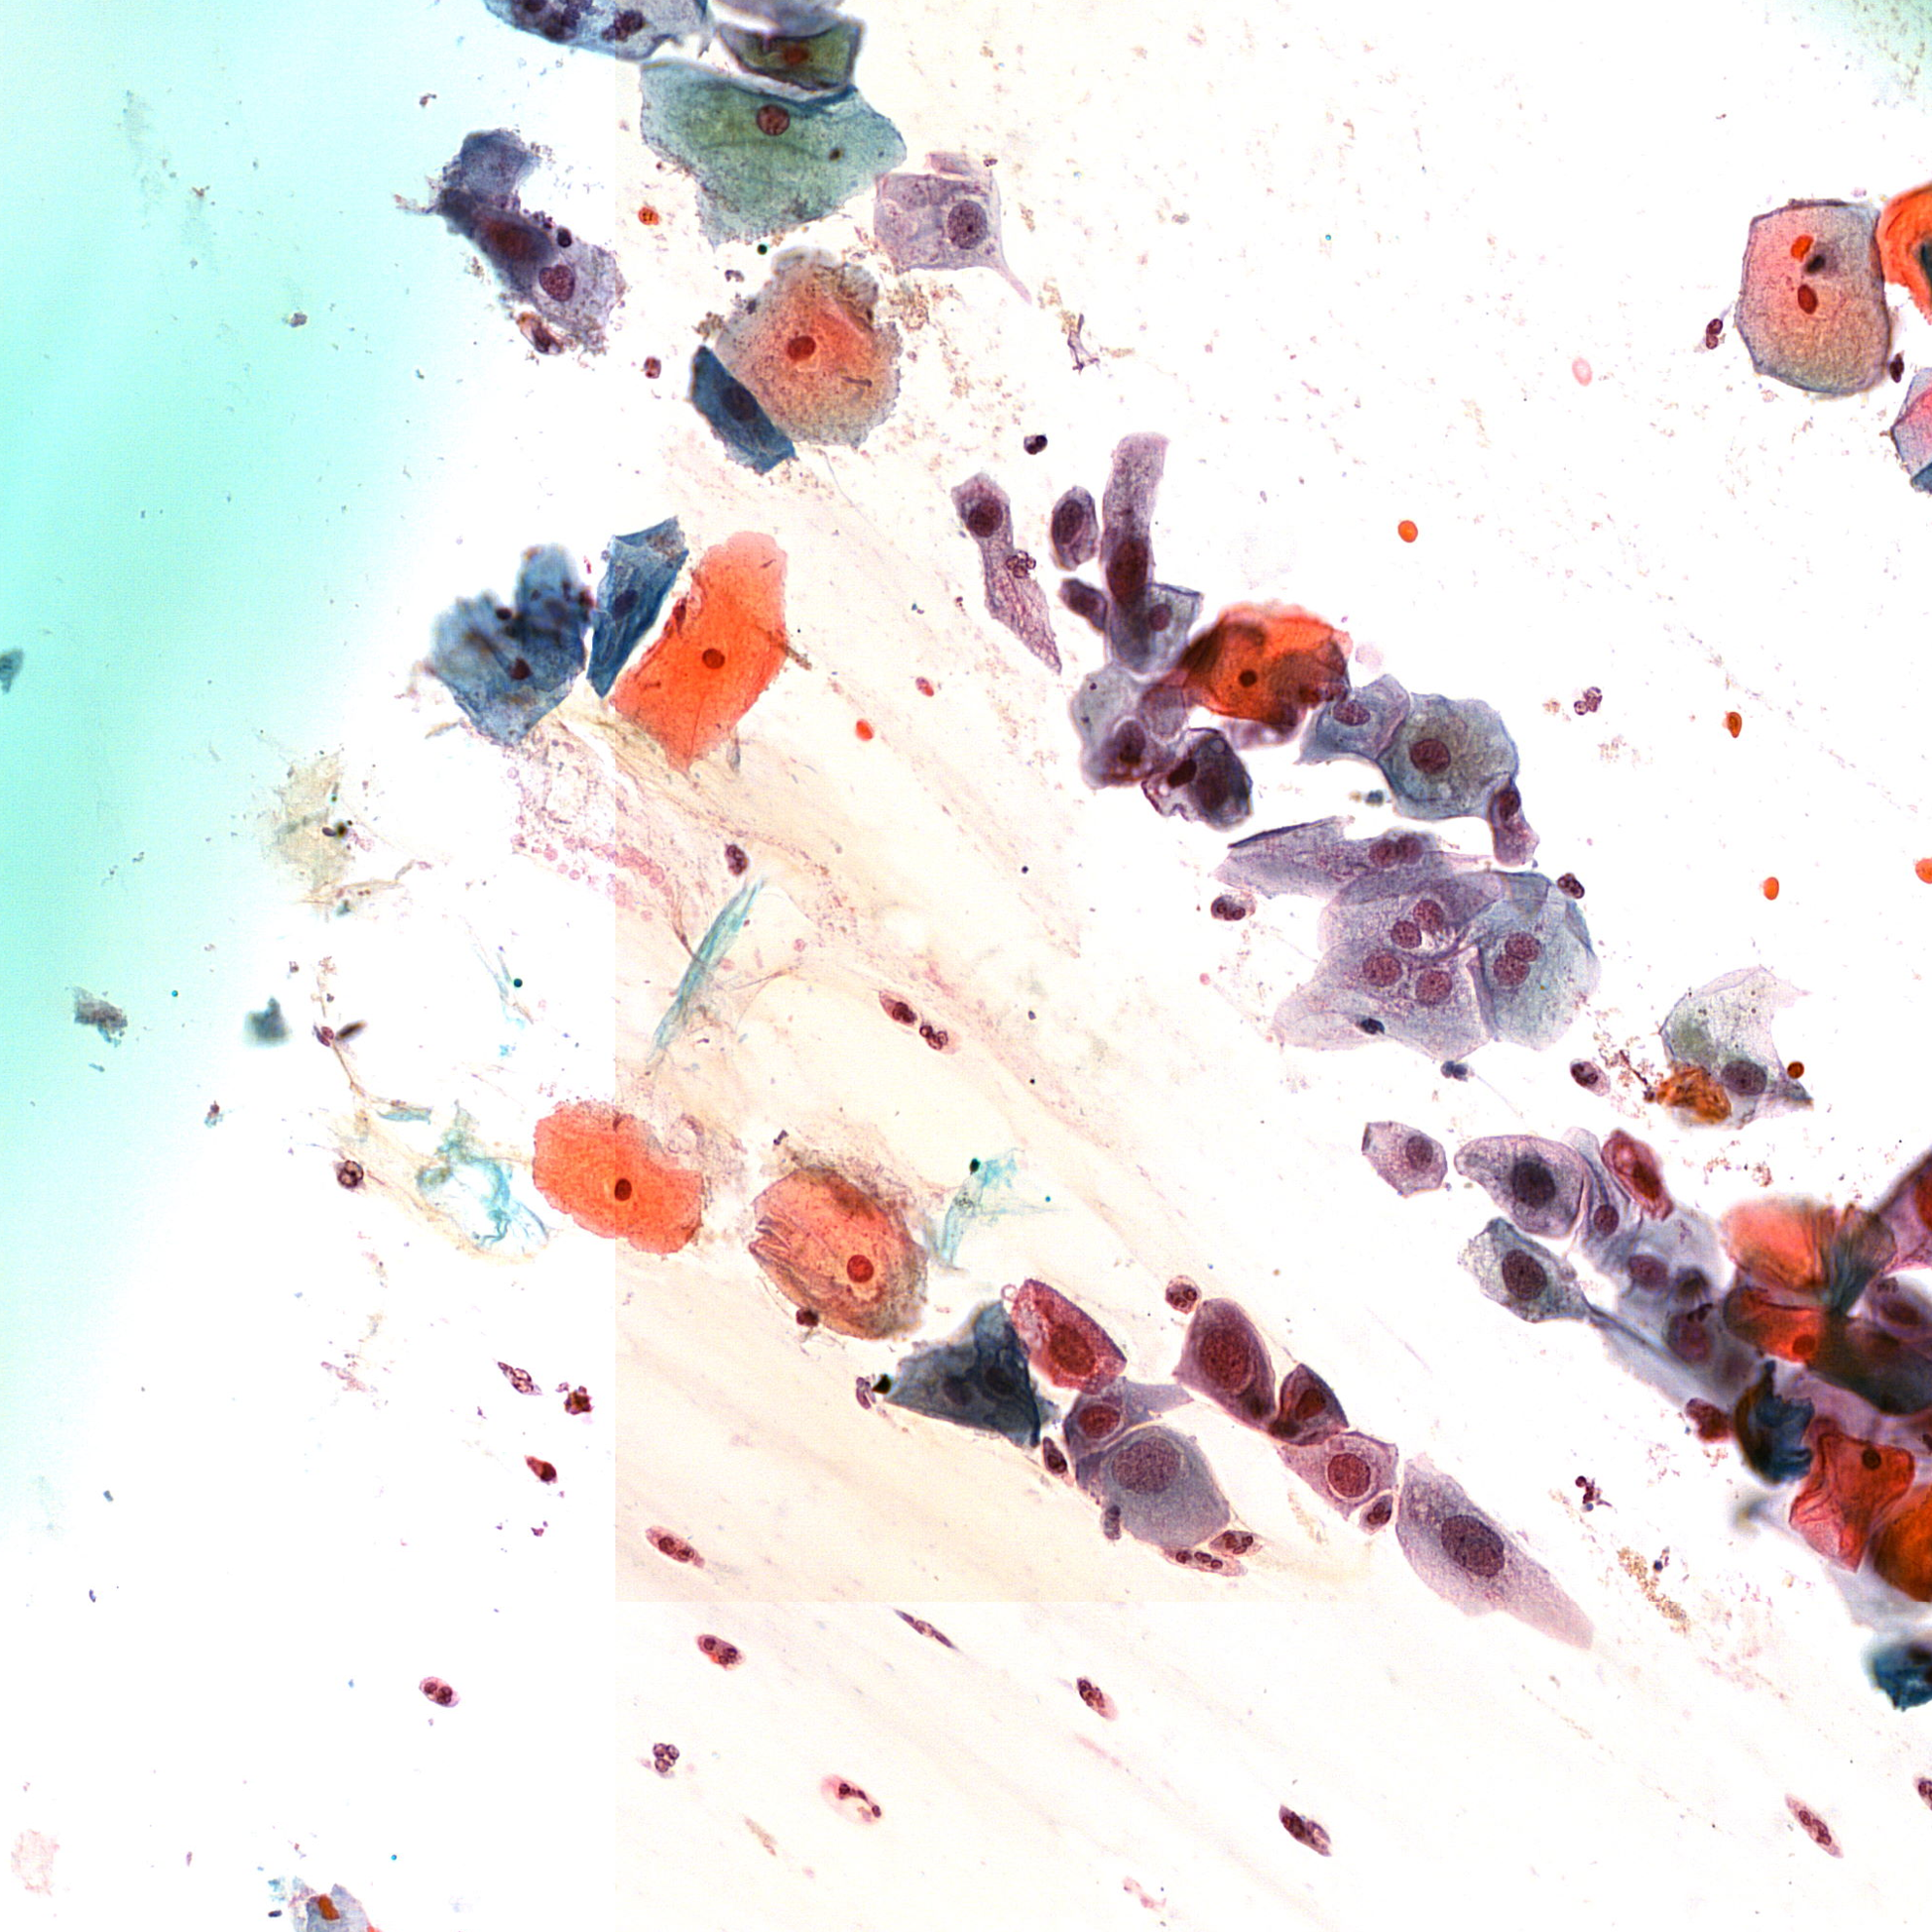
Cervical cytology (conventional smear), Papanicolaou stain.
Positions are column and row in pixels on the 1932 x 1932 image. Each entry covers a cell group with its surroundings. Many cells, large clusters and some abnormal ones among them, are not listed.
Abnormal epithelial cells at column 543, row 280
Normal cells (NILM) at column 1812, row 297
Normal cells (NILM) at column 799, row 361
Abnormal epithelial cells at column 1146, row 477
Normal cells (NILM) at column 620, row 1181
Normal cells (NILM) at column 843, row 1251